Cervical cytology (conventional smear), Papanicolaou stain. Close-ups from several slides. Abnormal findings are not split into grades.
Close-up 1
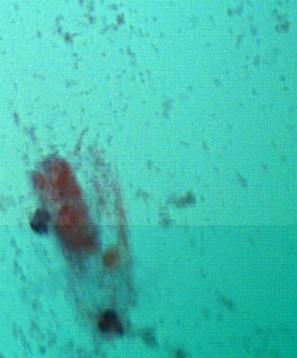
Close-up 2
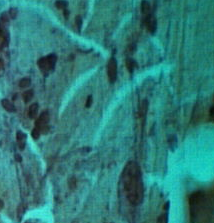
Close-up 1: not suitable for evaluation
Close-up 2: not suitable for evaluation